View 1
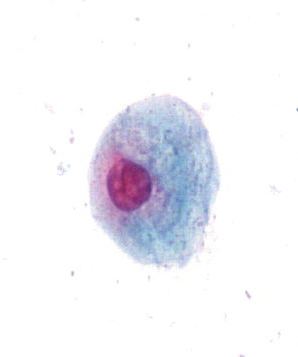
Papanicolaou-stained cervical smear.
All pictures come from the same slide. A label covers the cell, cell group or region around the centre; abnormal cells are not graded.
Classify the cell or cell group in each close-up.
Classified as abnormal epithelial cells.
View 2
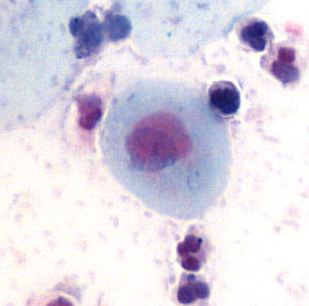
Classified as abnormal epithelial cells.
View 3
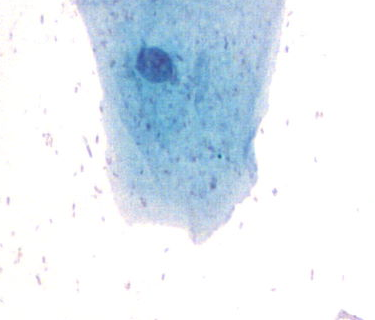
Read as normal, NILM.
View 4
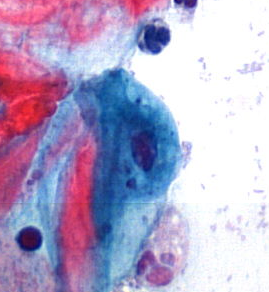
Seen here: normal, NILM.
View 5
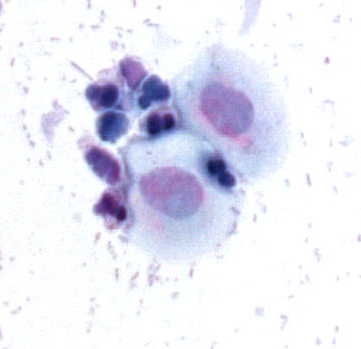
Abnormal epithelial cells.
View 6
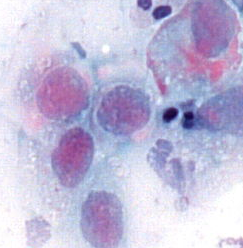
Abnormal epithelial cells.